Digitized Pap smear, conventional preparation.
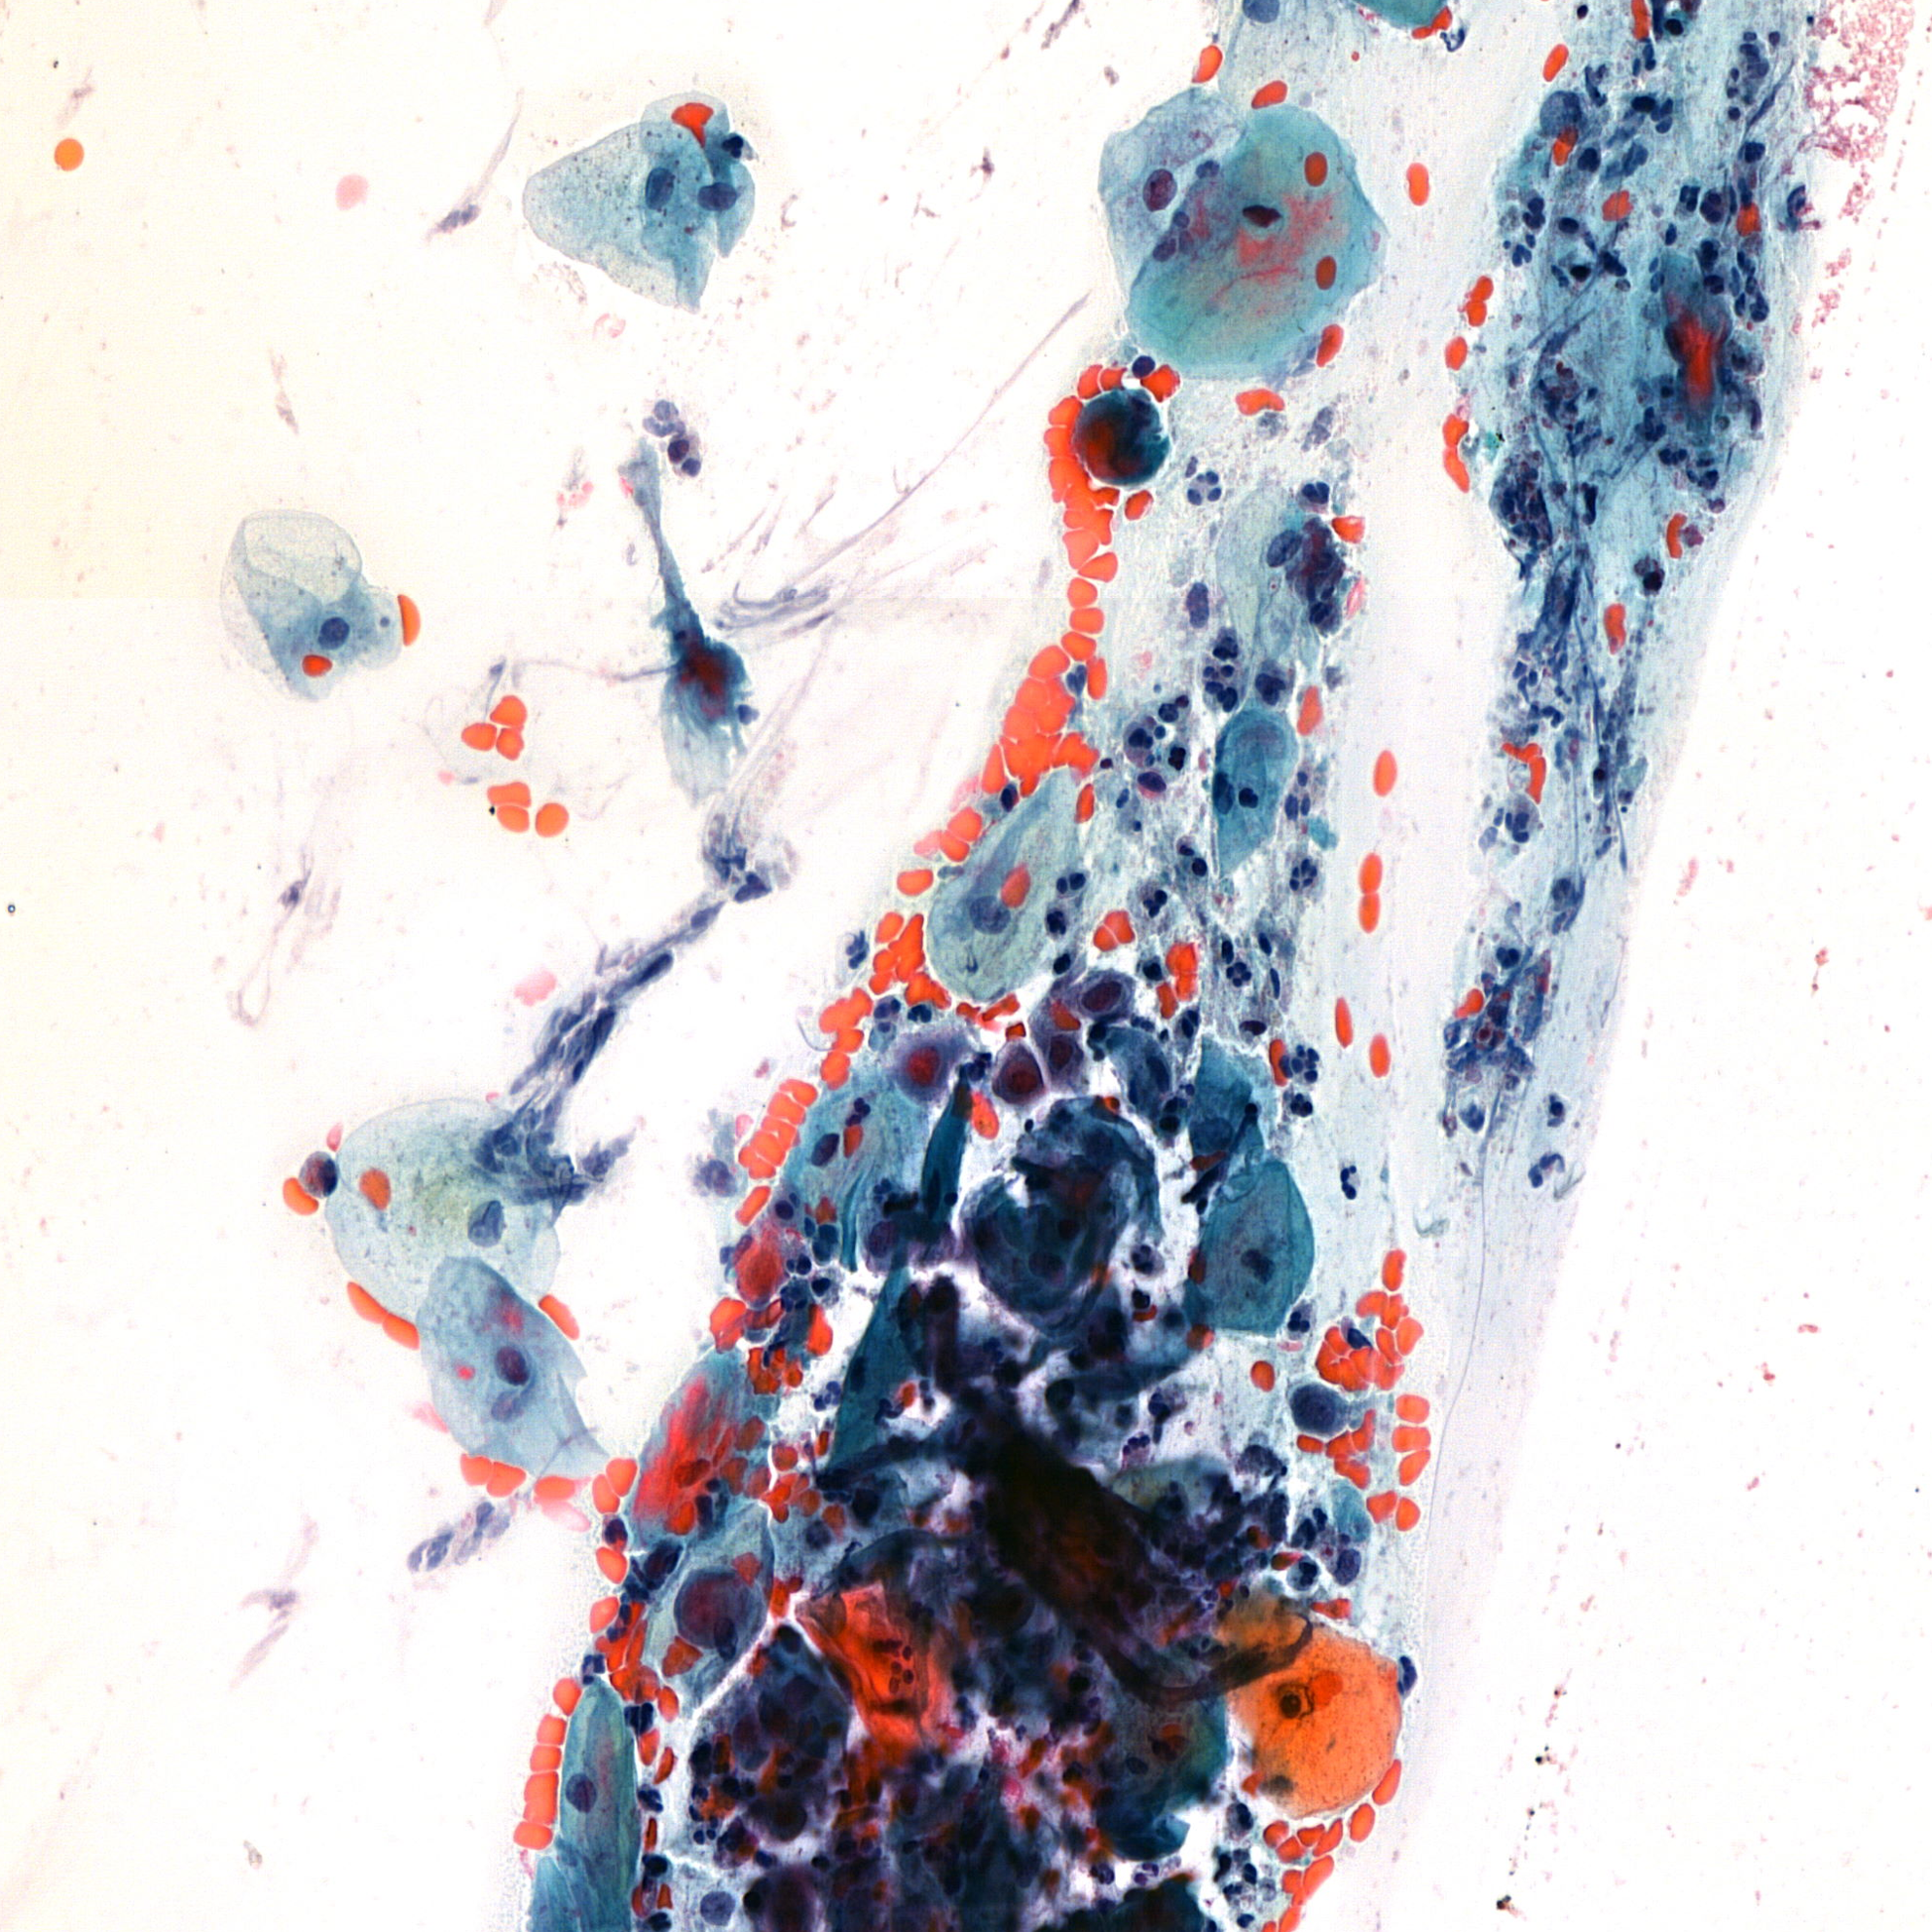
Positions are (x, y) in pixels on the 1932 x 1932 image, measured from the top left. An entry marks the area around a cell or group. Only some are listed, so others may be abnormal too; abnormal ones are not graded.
Normal cells (NILM) at (693, 206)
Normal cells (NILM) at (556, 1185)
Normal cells (NILM) at (1240, 1218)
Normal cells (NILM) at (518, 1373)
Normal cells (NILM) at (1327, 1729)
Normal cells (NILM) at (599, 1785)